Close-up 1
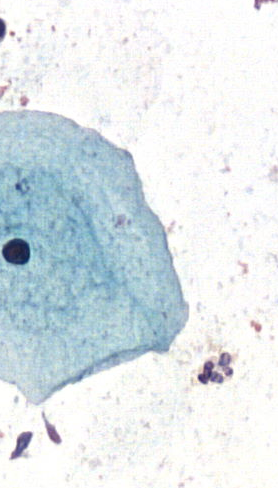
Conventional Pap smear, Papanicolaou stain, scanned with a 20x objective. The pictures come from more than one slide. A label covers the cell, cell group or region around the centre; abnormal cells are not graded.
Read as not interpretable.
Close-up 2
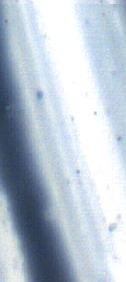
Interpretation: not interpretable.
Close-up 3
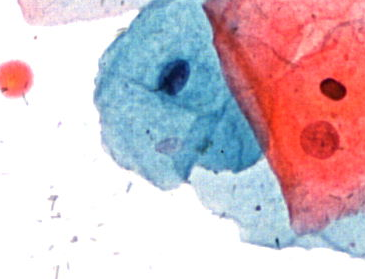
No epithelial abnormality (NILM).
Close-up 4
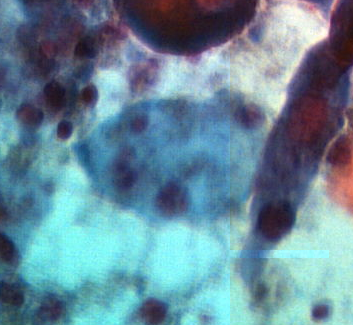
Seen here: not interpretable.
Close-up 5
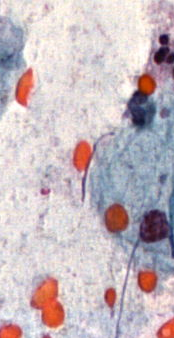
Classified as no epithelial abnormality (NILM).
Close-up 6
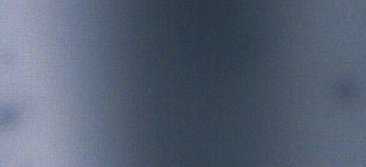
Read as not interpretable.